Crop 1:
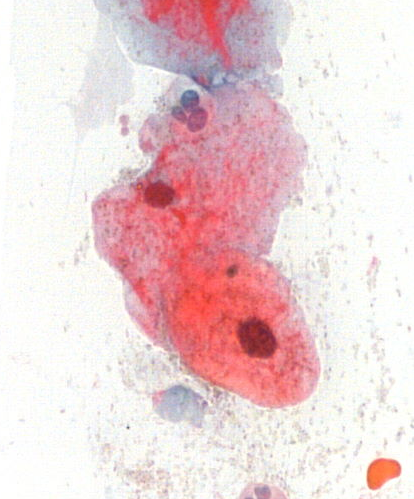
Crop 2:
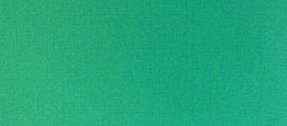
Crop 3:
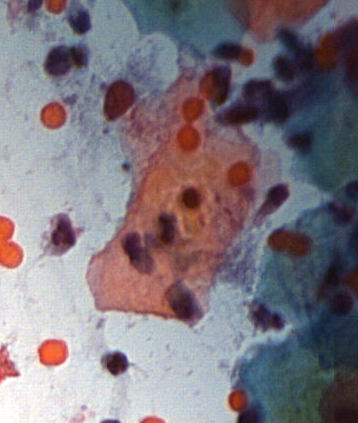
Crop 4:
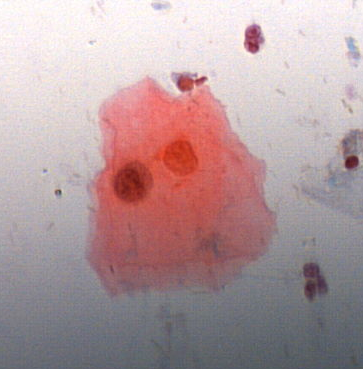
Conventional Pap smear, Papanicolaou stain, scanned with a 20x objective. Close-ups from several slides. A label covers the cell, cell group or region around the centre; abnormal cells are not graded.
Crop 1: normal cells (NILM)
Crop 2: not suitable for evaluation
Crop 3: normal cells (NILM)
Crop 4: normal cells (NILM)